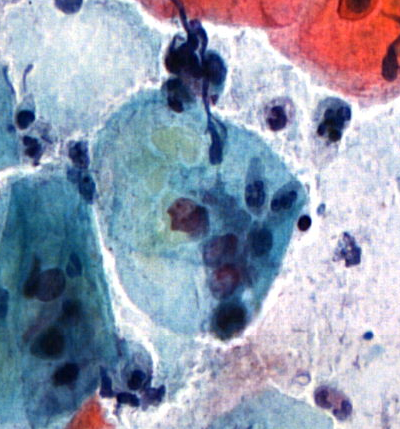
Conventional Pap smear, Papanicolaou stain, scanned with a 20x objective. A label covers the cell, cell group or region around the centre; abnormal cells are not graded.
Normal cells (NILM).